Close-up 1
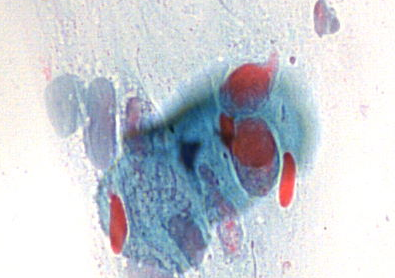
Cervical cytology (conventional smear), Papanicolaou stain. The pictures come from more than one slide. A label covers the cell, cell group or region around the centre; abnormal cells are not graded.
Classified as normal, NILM.
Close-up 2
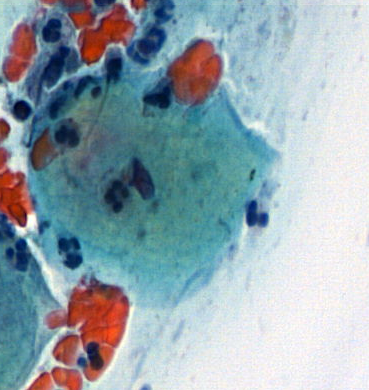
Normal, NILM.
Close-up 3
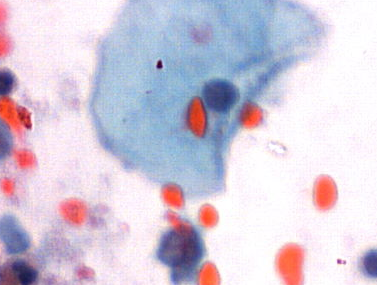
Read as normal, NILM.
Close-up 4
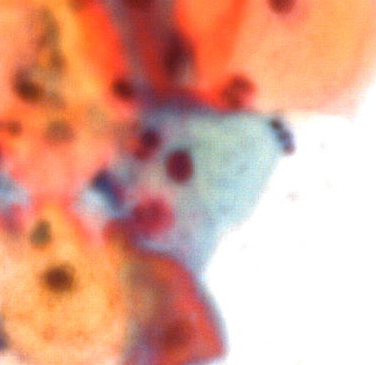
Read as not interpretable.